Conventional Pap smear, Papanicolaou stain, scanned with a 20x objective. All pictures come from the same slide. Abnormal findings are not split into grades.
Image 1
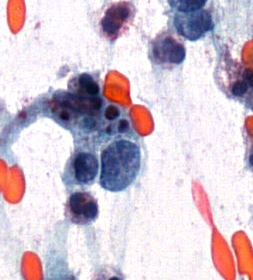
Screening result: epithelial cell abnormality
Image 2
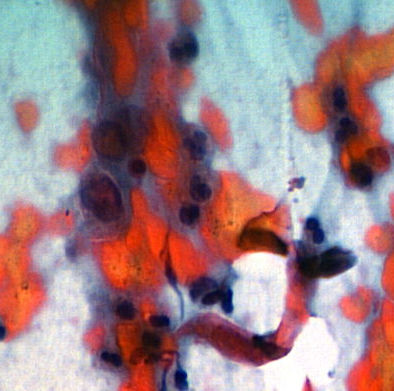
Screening result: epithelial cell abnormality
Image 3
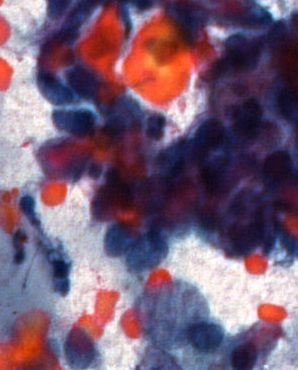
Screening result: epithelial cell abnormality
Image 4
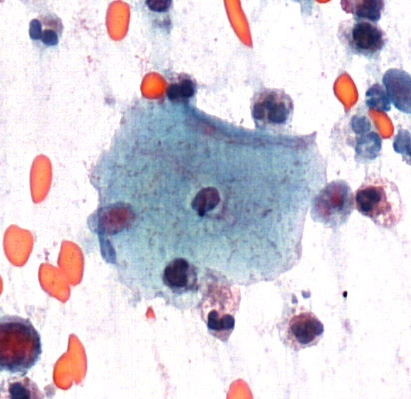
Screening result: no epithelial abnormality (NILM)
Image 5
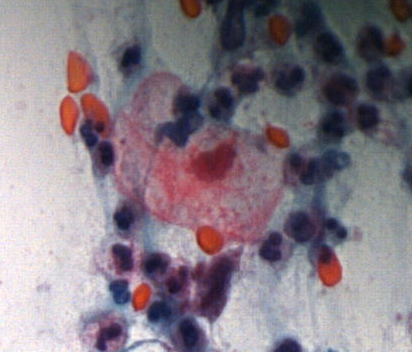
Screening result: epithelial cell abnormality
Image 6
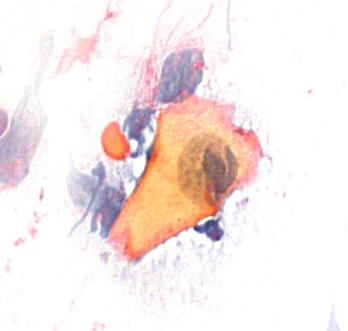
Screening result: epithelial cell abnormality
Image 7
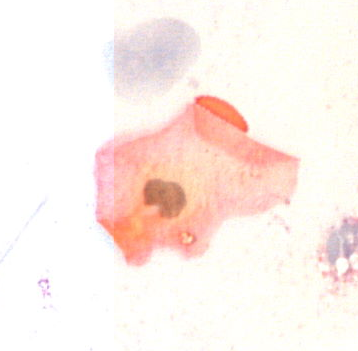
Screening result: epithelial cell abnormality
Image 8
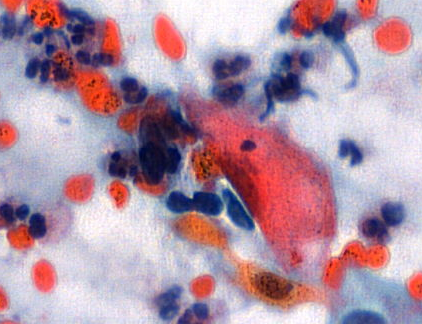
Screening result: epithelial cell abnormality